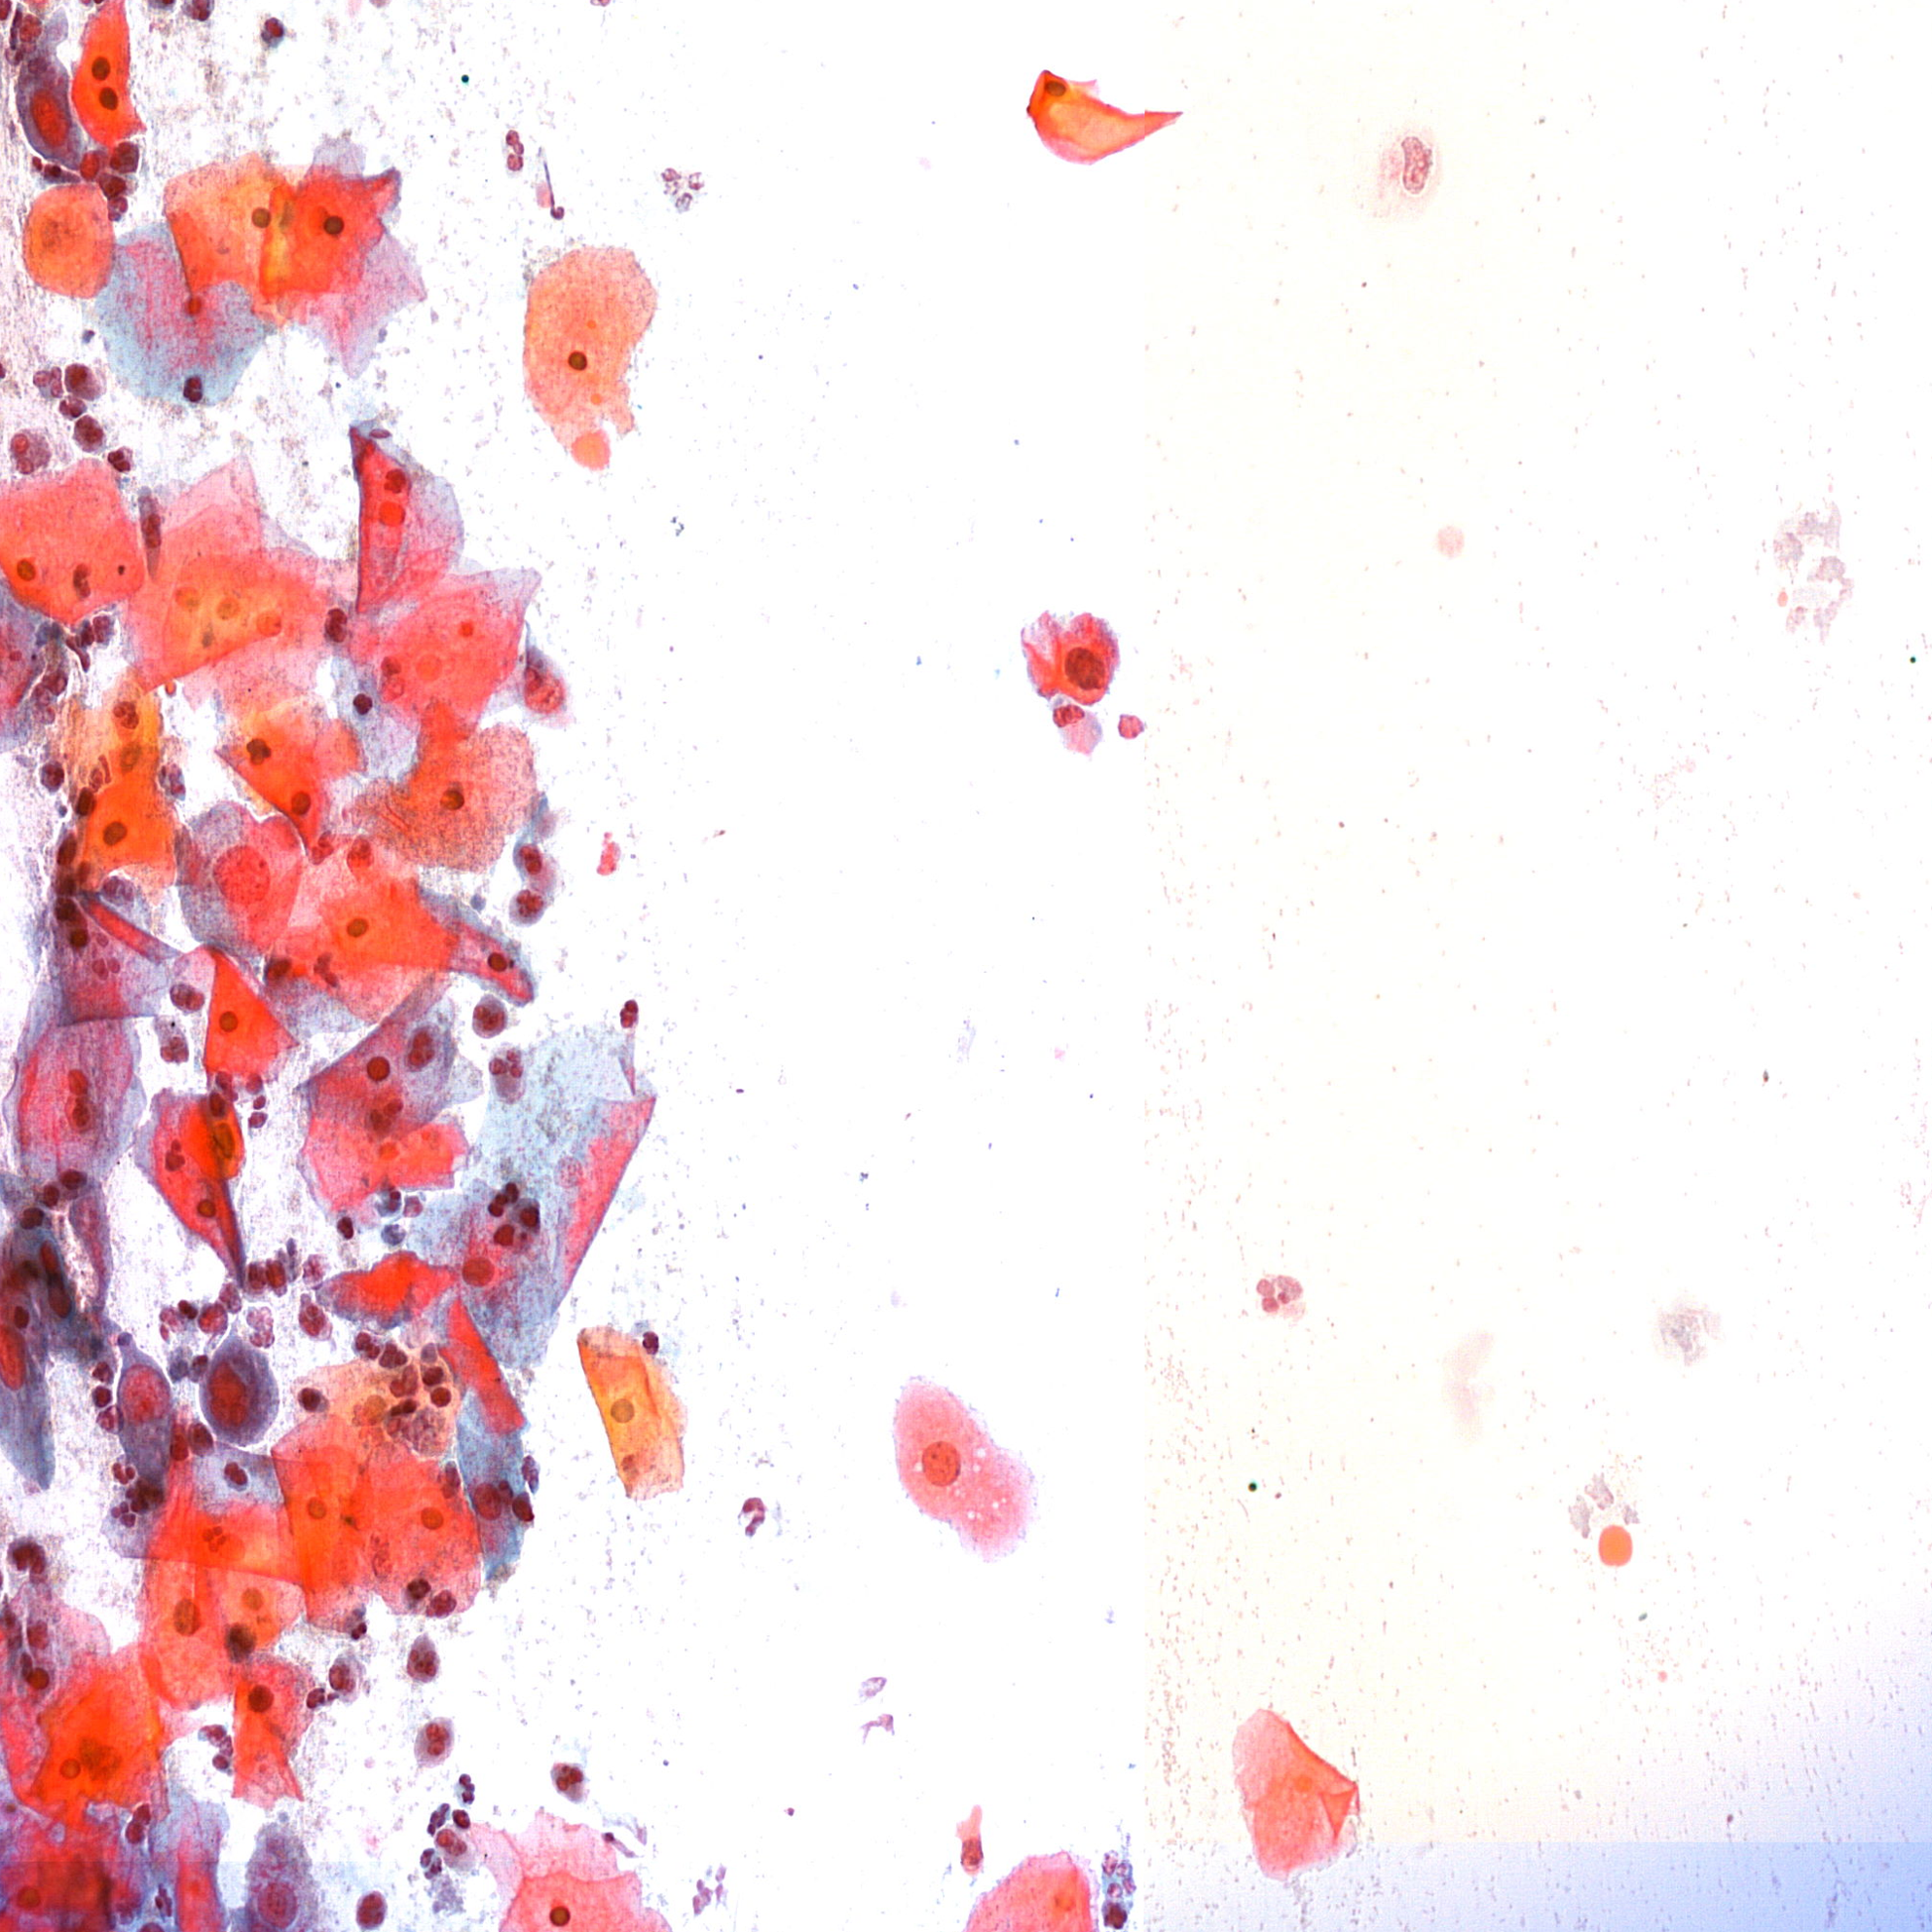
Conventional Pap smear, Papanicolaou stain, scanned with a 20x objective.
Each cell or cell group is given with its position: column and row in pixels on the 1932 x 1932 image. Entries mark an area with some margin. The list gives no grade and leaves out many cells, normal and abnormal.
Normal cells (NILM) at column 582, row 343
Normal cells (NILM) at column 1046, row 637
Normal cells (NILM) at column 436, row 675
Normal cells (NILM) at column 425, row 938
Normal cells (NILM) at column 390, row 1125
Normal cells (NILM) at column 636, row 1410
Normal cells (NILM) at column 954, row 1464
Normal cells (NILM) at column 114, row 1757